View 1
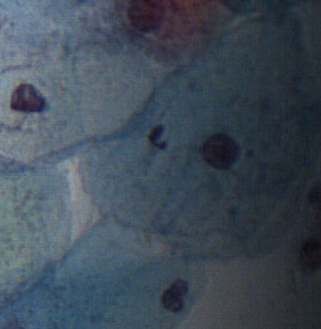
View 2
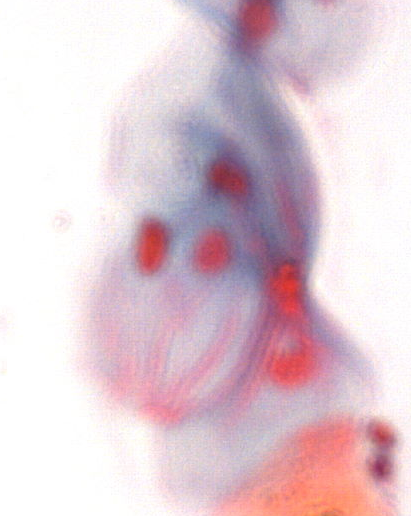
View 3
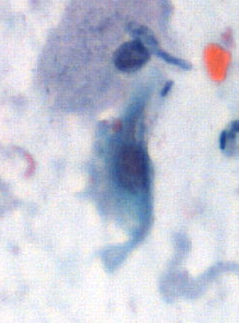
Digitized Pap smear, conventional preparation.
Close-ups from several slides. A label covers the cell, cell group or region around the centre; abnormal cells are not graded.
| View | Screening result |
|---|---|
| 1 | normal cells (NILM) |
| 2 | not interpretable |
| 3 | normal cells (NILM) |